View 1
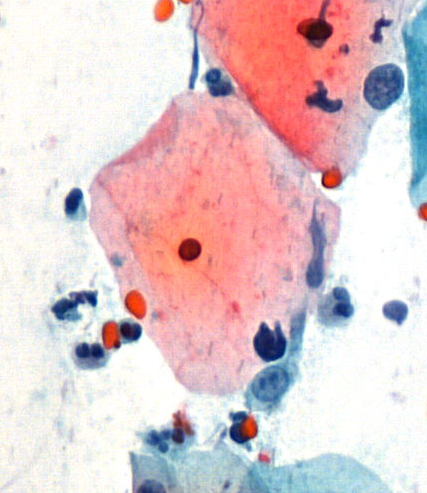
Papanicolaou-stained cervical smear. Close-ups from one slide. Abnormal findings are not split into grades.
Classified as no epithelial abnormality (NILM).
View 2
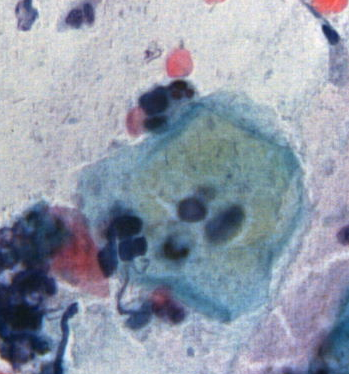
Seen here: no epithelial abnormality (NILM).
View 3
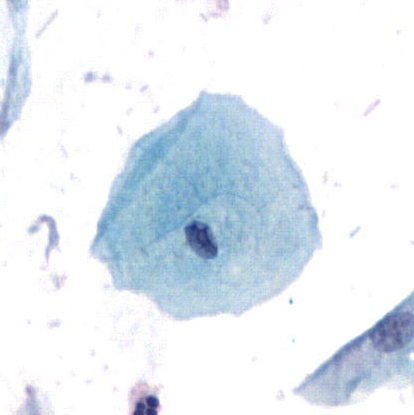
Read as no epithelial abnormality (NILM).
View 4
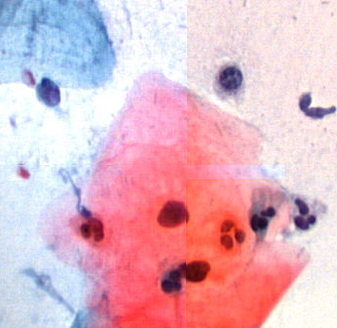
Classified as no epithelial abnormality (NILM).
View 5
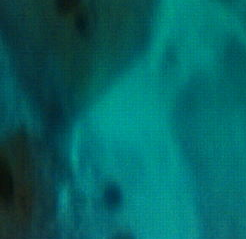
Interpretation: not suitable for evaluation.
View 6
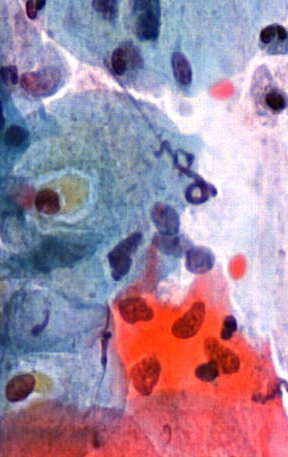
No epithelial abnormality (NILM).